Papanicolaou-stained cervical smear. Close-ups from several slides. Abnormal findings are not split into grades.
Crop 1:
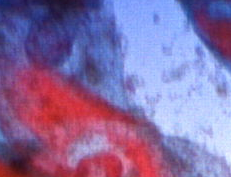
{"screening_result": "abnormal cells (epithelial cell abnormality)"}
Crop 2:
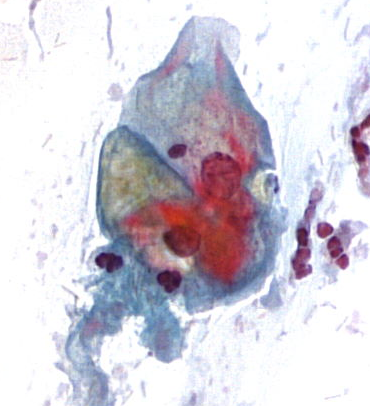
{"screening_result": "normal cells (NILM)"}
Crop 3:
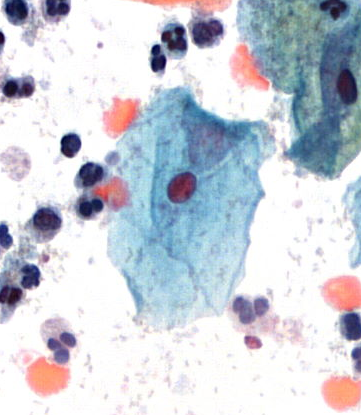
{"screening_result": "normal cells (NILM)"}
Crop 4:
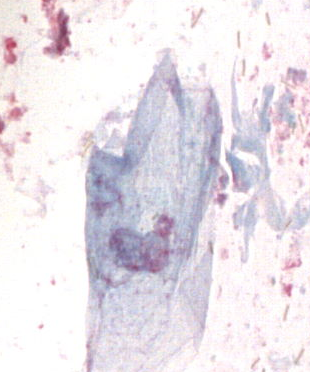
{"screening_result": "not interpretable"}